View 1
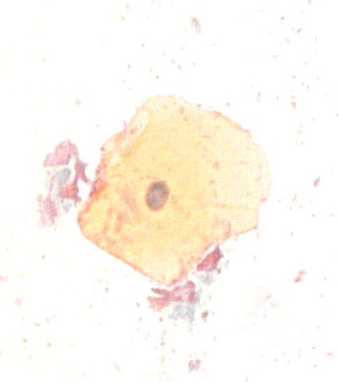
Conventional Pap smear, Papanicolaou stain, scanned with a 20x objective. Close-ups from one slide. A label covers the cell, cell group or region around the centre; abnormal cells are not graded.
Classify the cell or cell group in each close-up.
Classified as negative for intraepithelial lesion or malignancy (NILM).
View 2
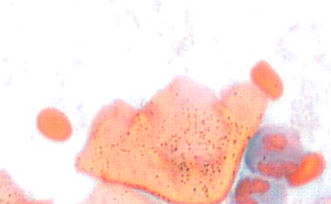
Seen here: unsuitable for assessment.
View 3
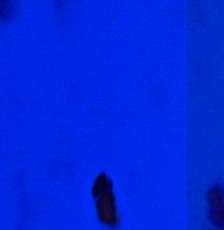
Interpretation: unsuitable for assessment.
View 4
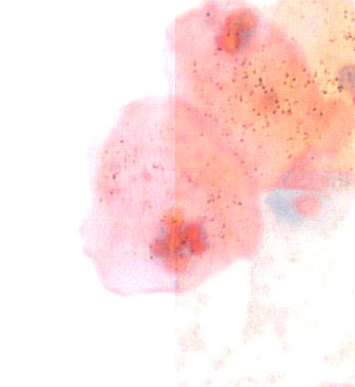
Interpretation: unsuitable for assessment.